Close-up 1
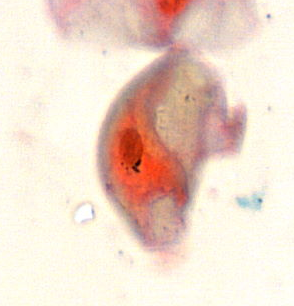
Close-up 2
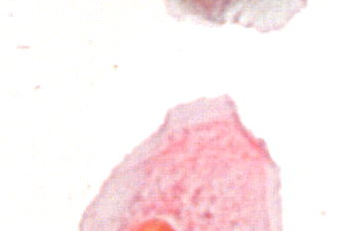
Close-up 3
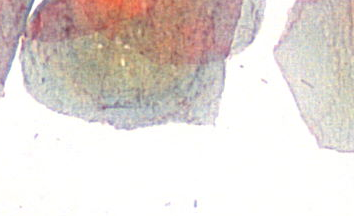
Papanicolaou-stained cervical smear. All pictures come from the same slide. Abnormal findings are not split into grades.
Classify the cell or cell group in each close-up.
Close-up 1: not suitable for evaluation
Close-up 2: not suitable for evaluation
Close-up 3: not suitable for evaluation